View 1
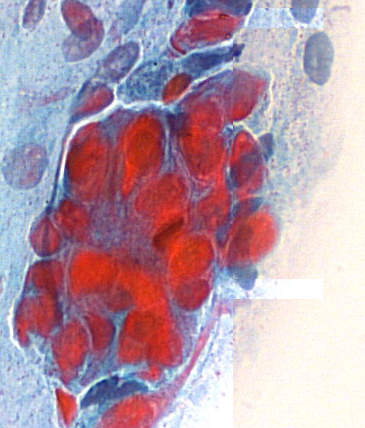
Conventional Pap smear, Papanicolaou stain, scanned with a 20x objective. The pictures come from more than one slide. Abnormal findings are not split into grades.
Interpretation: no epithelial abnormality (NILM).
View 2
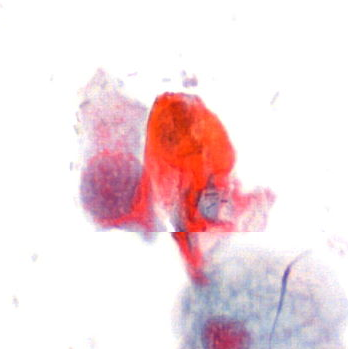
Interpretation: unsuitable for assessment.